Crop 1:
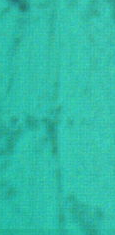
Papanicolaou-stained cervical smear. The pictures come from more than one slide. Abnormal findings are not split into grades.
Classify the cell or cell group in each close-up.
Read as not suitable for evaluation.
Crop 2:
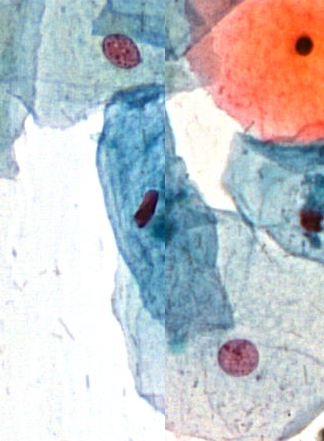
Interpretation: normal cells (NILM).
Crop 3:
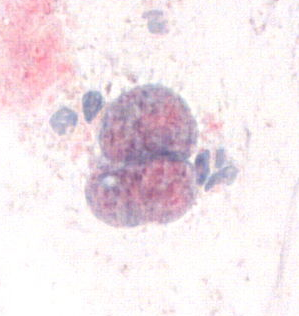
Seen here: not suitable for evaluation.
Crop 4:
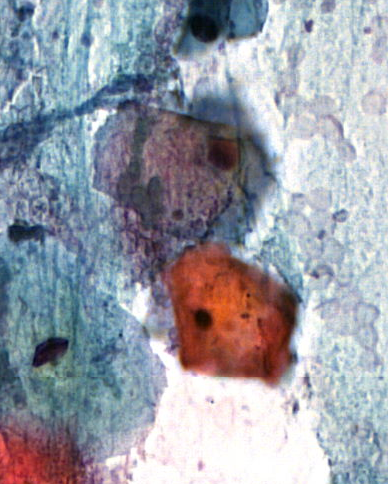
Read as not suitable for evaluation.
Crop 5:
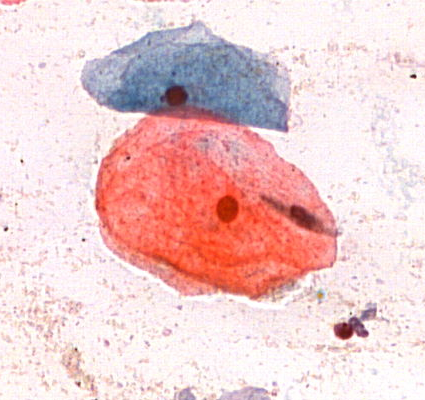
Seen here: normal cells (NILM).
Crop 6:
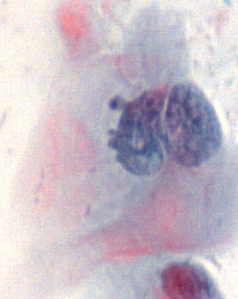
Seen here: abnormal epithelial cells.